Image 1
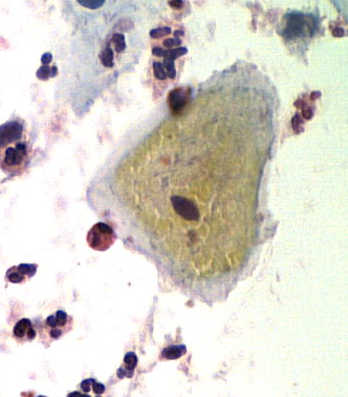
Digitized Pap smear, conventional preparation.
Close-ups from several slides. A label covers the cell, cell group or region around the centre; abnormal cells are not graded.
Screening result: negative for intraepithelial lesion or malignancy (NILM)
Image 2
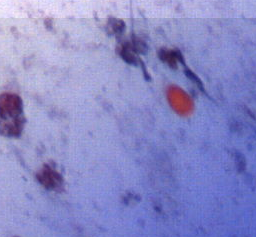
Screening result: not interpretable